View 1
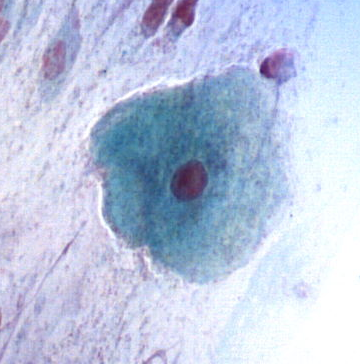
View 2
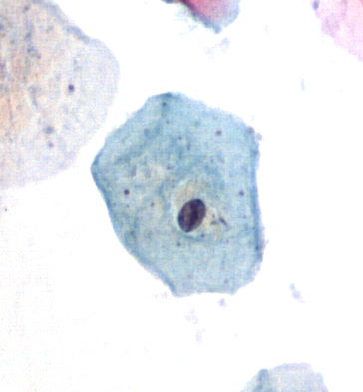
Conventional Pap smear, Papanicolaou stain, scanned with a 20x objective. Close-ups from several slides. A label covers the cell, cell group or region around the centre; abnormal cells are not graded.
{"view_1": "normal cells (NILM)", "view_2": "normal cells (NILM)"}